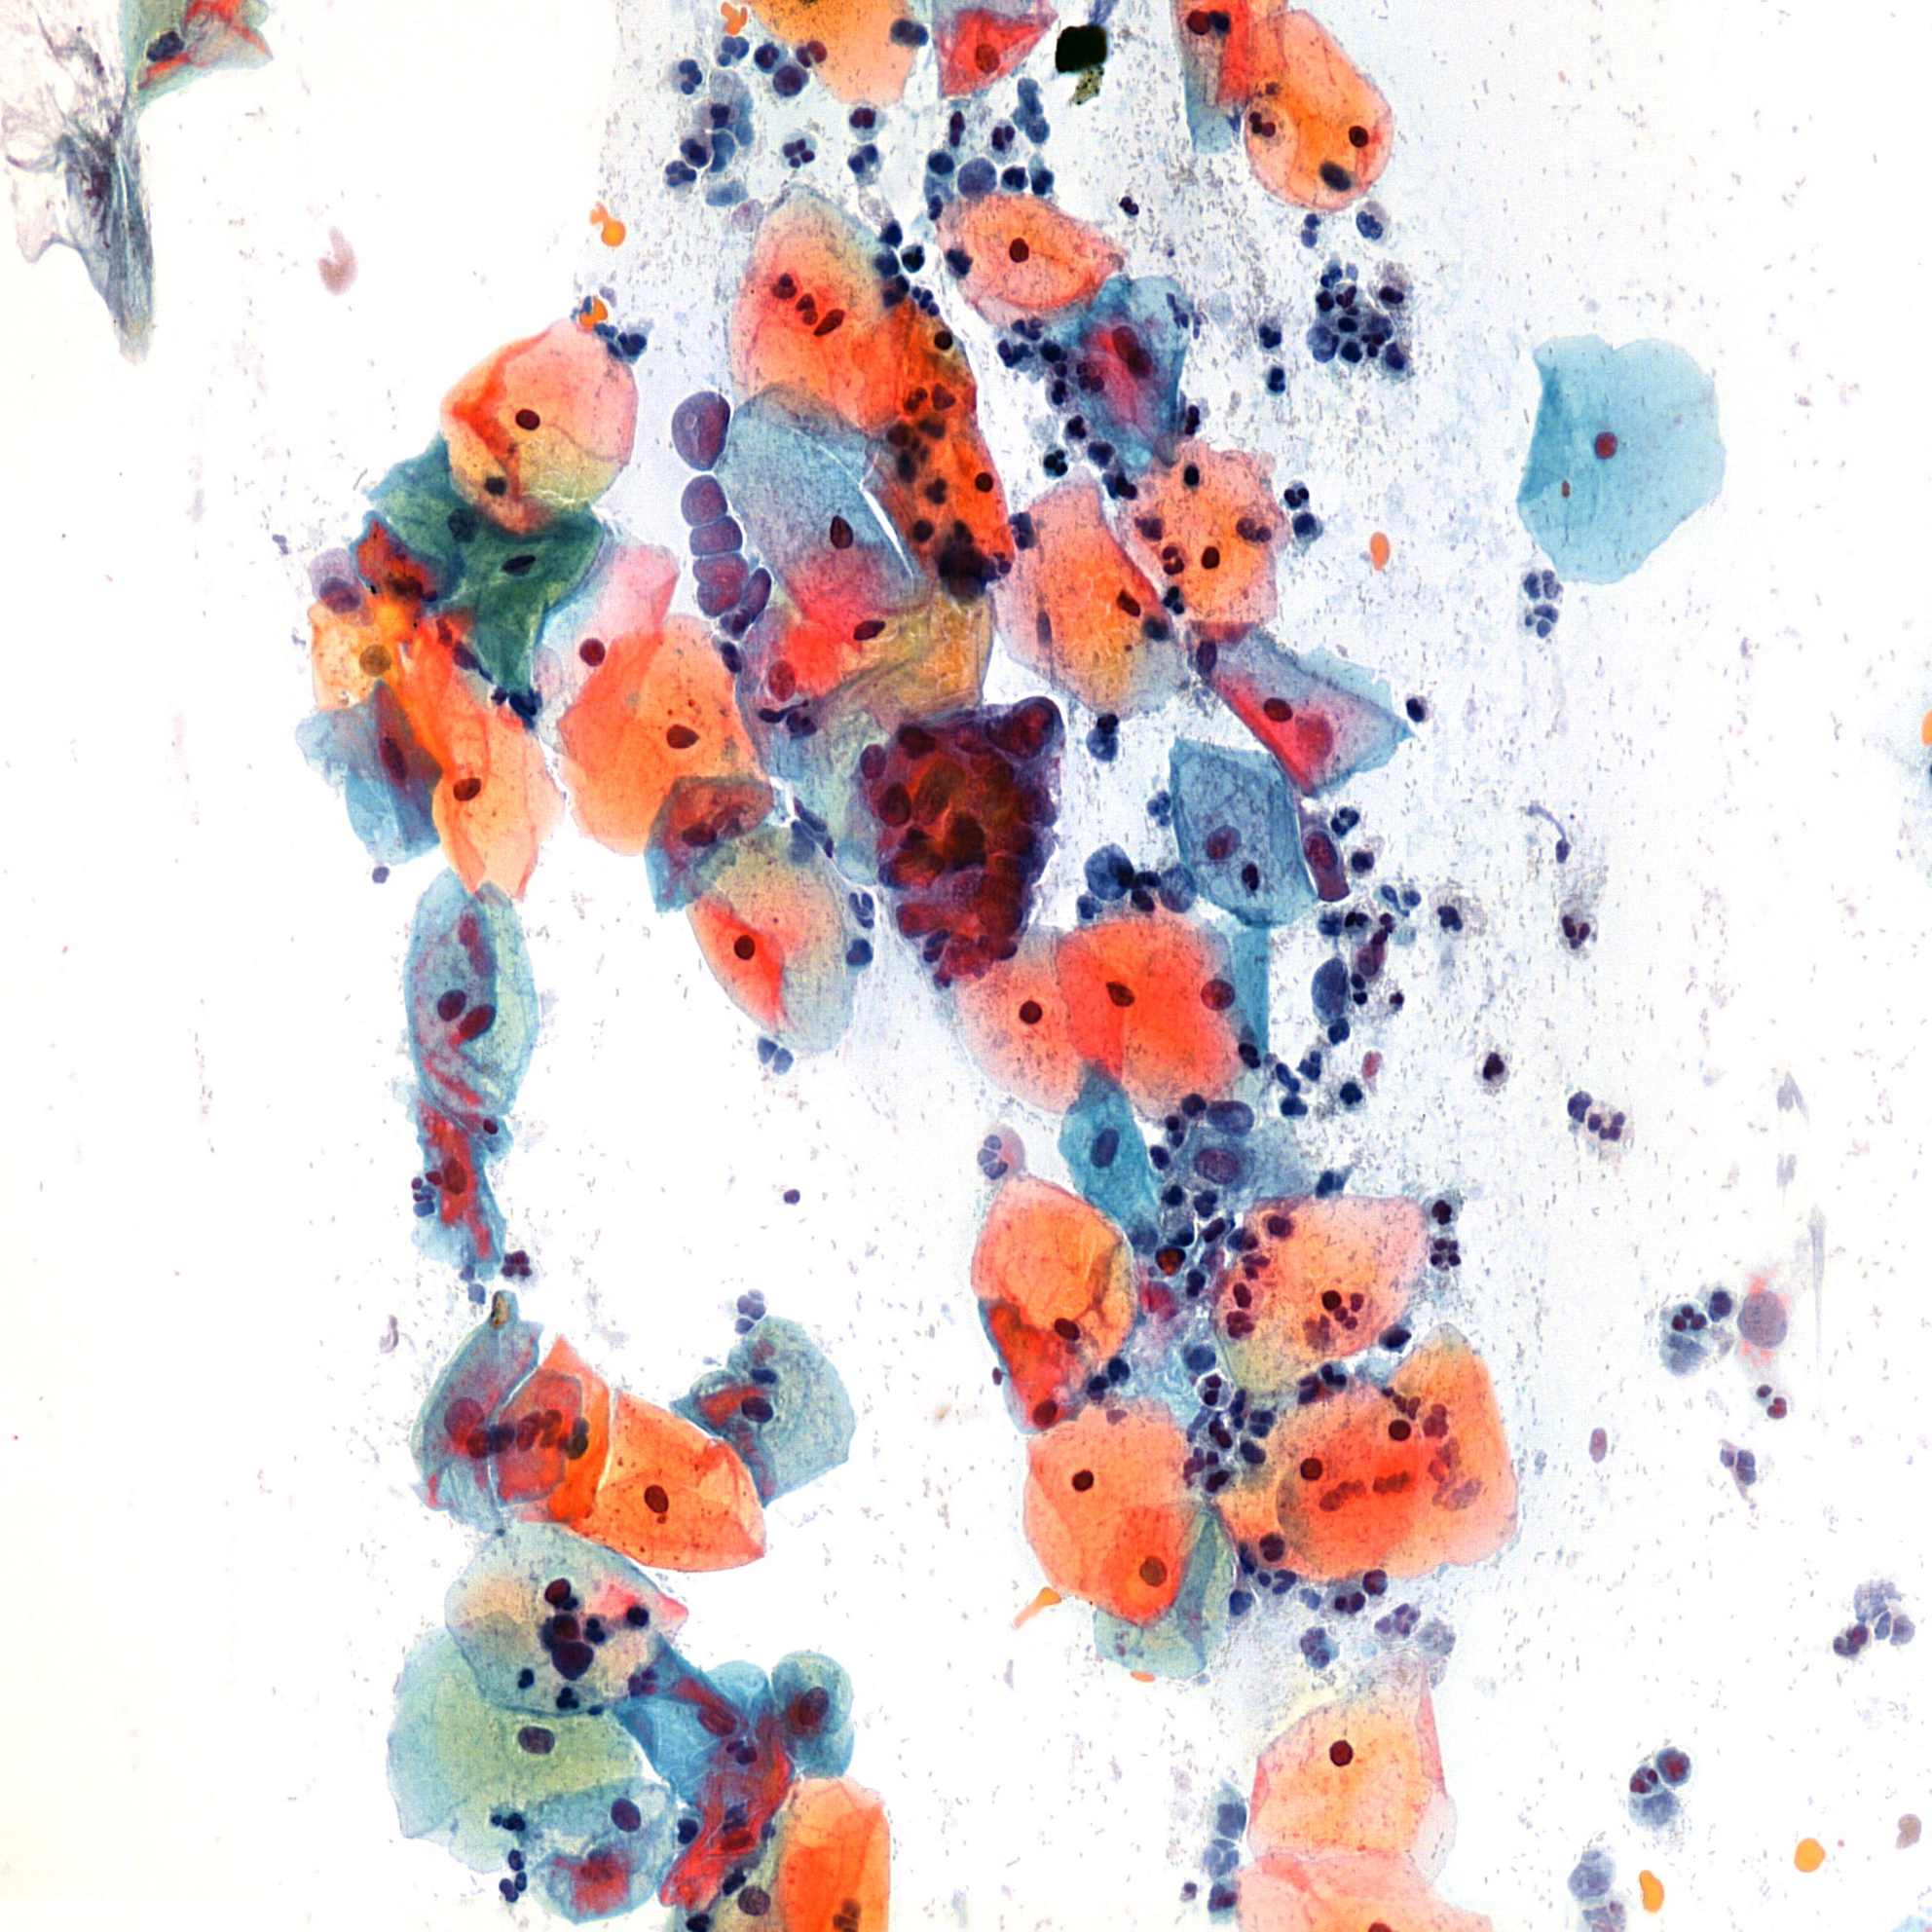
Papanicolaou-stained cervical smear.
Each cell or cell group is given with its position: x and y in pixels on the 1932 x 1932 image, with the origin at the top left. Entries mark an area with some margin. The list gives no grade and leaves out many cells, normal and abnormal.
1. Normal, NILM: x=1089, y=351
2. Normal, NILM: x=1622, y=460
3. Normal, NILM: x=491, y=571
4. Normal, NILM: x=376, y=782
5. Normal, NILM: x=1240, y=1017
6. Normal, NILM: x=474, y=1052
7. Normal, NILM: x=768, y=1402
8. Normal, NILM: x=489, y=1418